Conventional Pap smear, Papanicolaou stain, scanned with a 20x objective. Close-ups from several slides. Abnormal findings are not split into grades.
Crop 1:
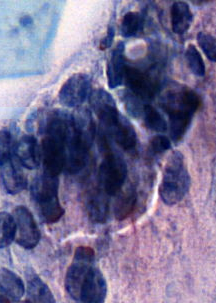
Screening result: abnormal cells (epithelial cell abnormality)
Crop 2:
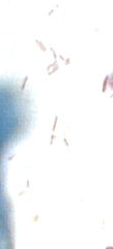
Screening result: not interpretable
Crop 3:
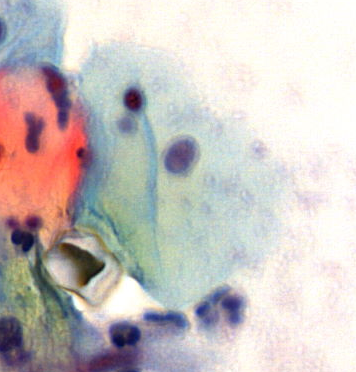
Screening result: not interpretable